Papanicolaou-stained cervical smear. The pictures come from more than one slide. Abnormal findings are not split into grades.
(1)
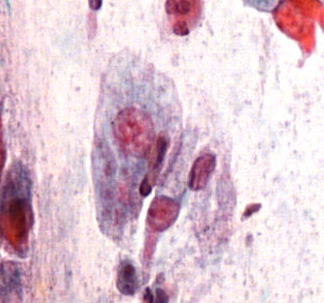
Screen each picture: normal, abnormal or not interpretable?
Read as epithelial cell abnormality.
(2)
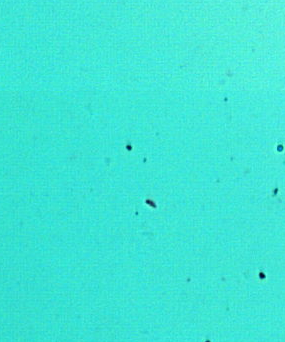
Unsuitable for assessment.
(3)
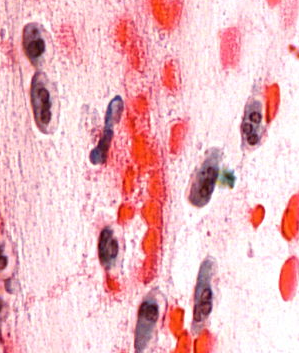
Interpretation: unsuitable for assessment.
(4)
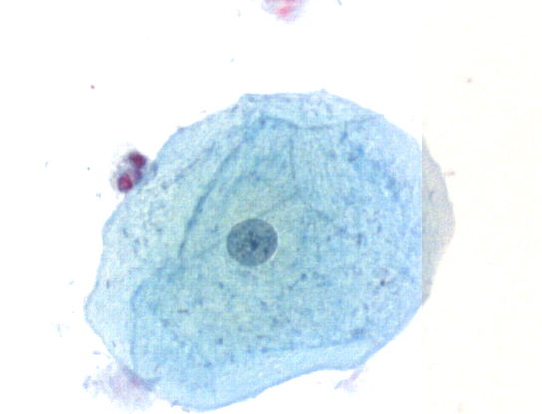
Seen here: negative for intraepithelial lesion or malignancy (NILM).
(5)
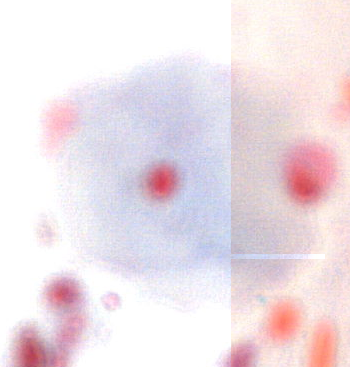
Seen here: unsuitable for assessment.